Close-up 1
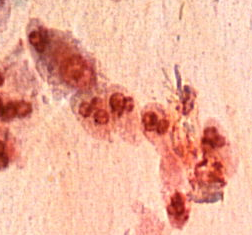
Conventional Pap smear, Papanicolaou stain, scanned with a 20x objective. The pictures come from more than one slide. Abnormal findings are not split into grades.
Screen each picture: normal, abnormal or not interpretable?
Classified as unsuitable for assessment.
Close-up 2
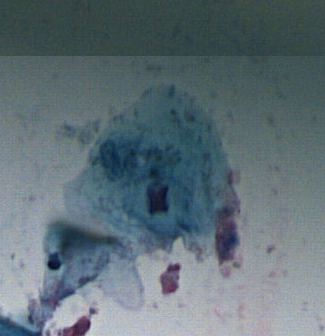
Seen here: no epithelial abnormality (NILM).
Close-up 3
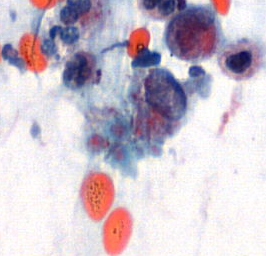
Read as abnormal cells (epithelial cell abnormality).